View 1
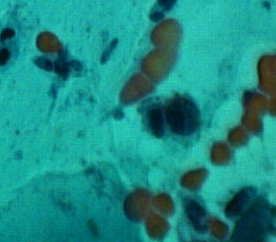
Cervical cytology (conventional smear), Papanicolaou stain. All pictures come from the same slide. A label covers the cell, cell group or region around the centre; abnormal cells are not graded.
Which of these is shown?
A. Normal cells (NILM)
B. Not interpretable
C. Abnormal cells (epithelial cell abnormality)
B. Not interpretable
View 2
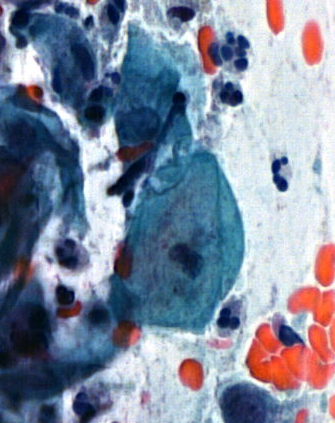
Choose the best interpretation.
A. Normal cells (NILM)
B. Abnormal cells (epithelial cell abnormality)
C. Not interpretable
A. Normal cells (NILM)
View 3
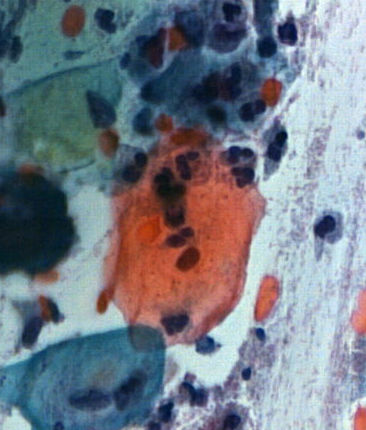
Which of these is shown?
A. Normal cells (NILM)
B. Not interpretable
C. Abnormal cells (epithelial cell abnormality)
A. Normal cells (NILM)